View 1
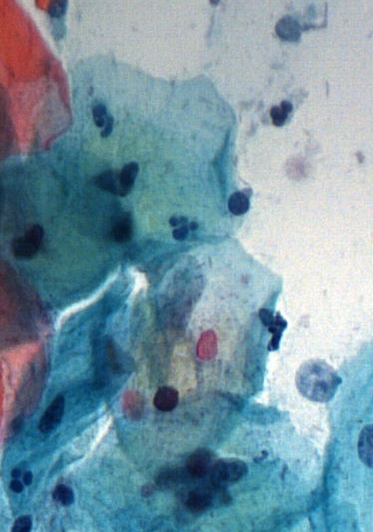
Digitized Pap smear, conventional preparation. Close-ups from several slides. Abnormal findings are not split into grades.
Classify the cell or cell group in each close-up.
Read as negative for intraepithelial lesion or malignancy (NILM).
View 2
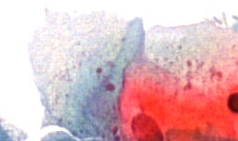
Read as not interpretable.
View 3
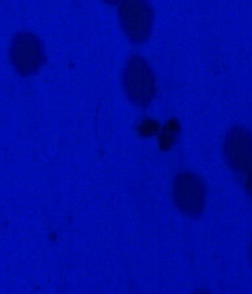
Read as not interpretable.
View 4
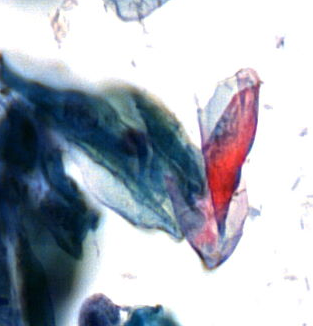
Seen here: not interpretable.
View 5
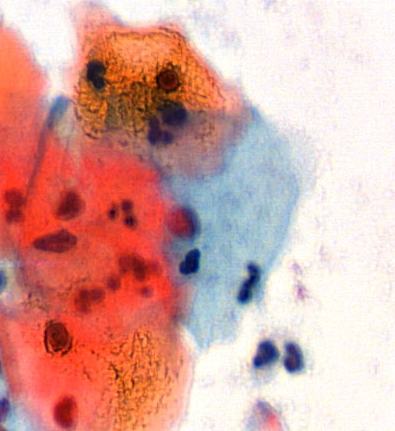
Seen here: not interpretable.